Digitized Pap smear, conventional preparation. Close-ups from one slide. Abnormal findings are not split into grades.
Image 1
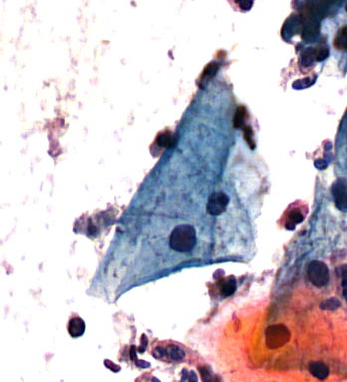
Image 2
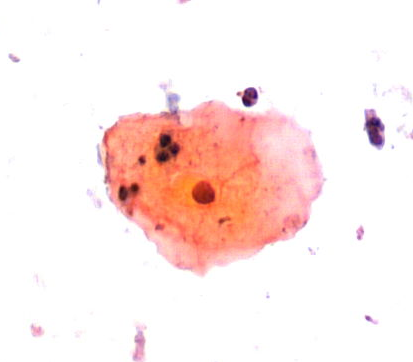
Image 1: negative for intraepithelial lesion or malignancy (NILM)
Image 2: negative for intraepithelial lesion or malignancy (NILM)